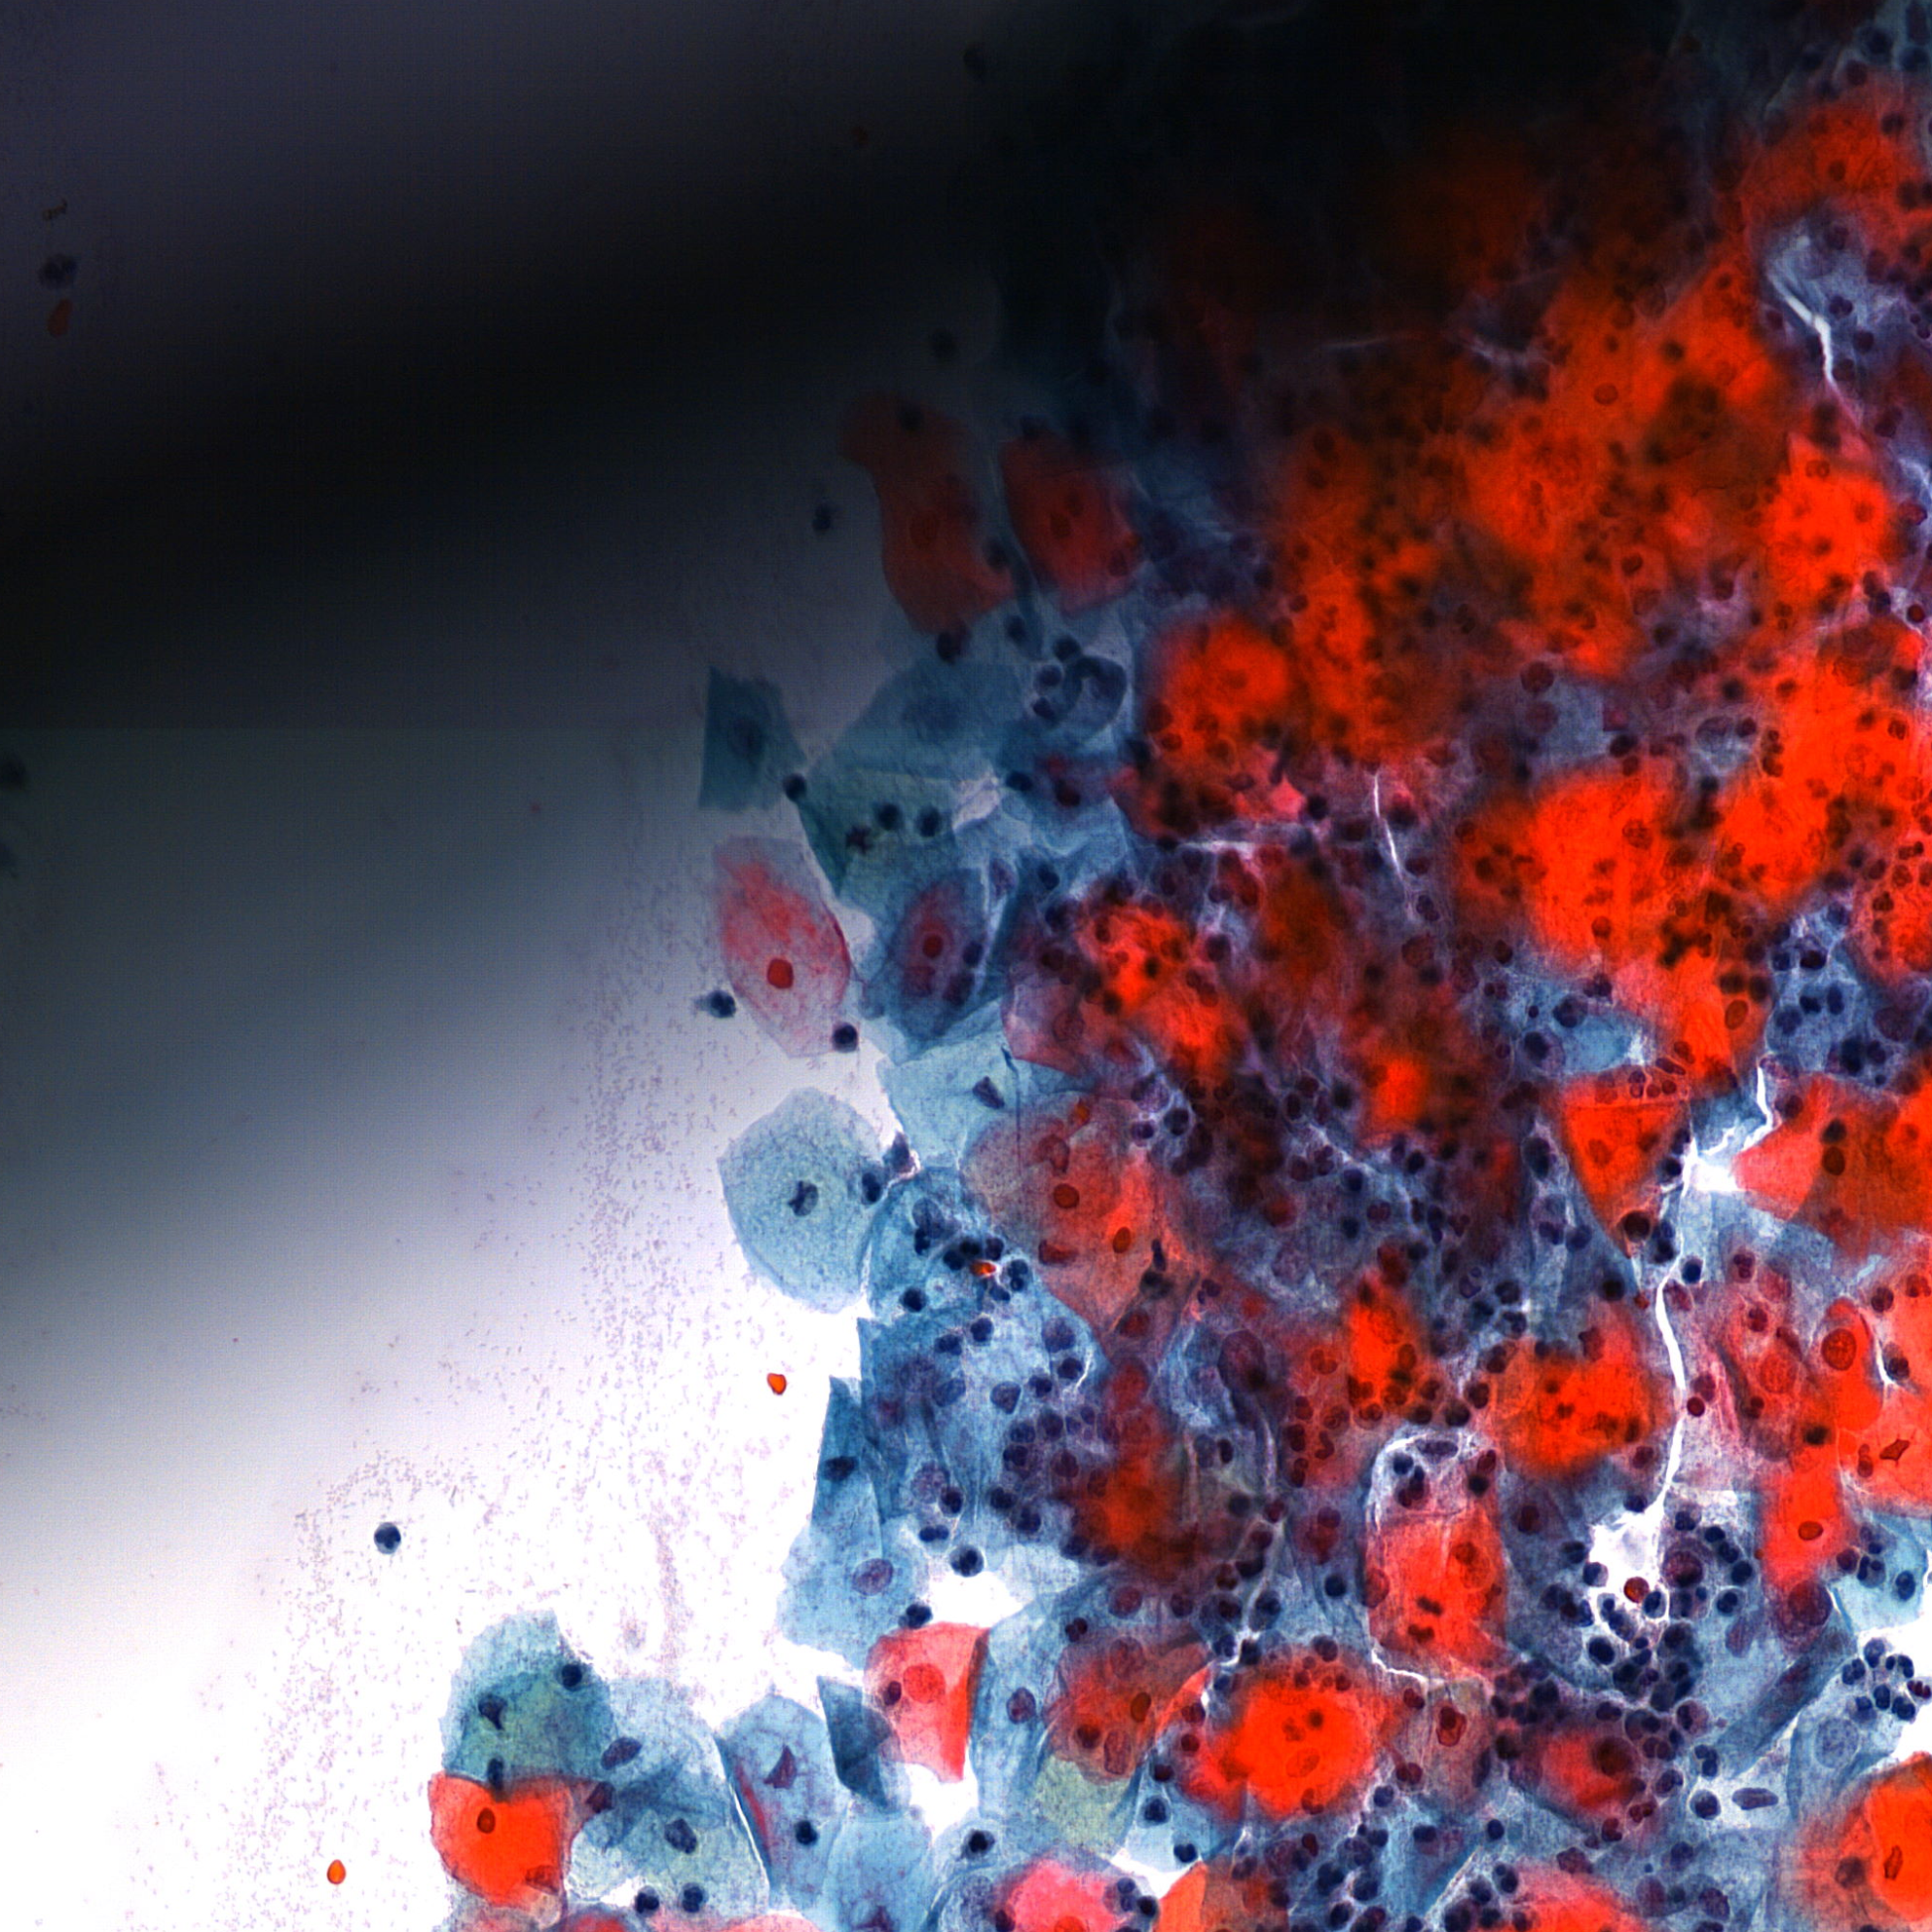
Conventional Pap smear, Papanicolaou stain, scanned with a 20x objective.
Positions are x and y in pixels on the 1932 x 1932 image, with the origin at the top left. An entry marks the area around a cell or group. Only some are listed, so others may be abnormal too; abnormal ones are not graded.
Normal cells (NILM): x=919, y=1091; x=1114, y=1205; x=1119, y=1505; x=1430, y=1582; x=1287, y=1745; x=1582, y=1769; x=1570, y=1908; x=1237, y=1917